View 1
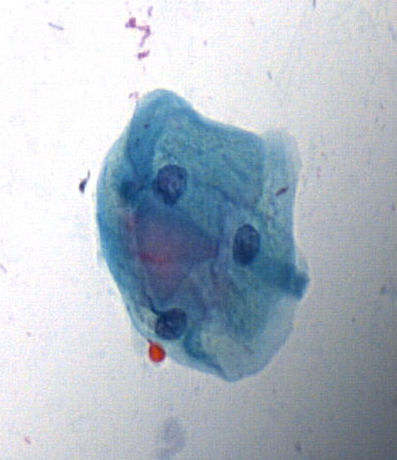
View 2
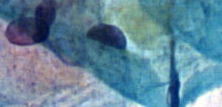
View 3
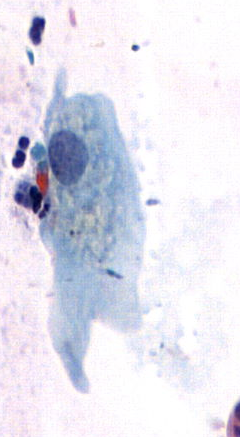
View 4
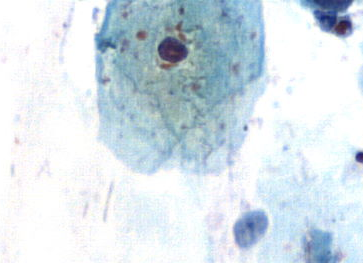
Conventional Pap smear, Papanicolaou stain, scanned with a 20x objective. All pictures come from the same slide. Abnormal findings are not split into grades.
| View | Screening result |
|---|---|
| 1 | negative for intraepithelial lesion or malignancy (NILM) |
| 2 | not suitable for evaluation |
| 3 | negative for intraepithelial lesion or malignancy (NILM) |
| 4 | negative for intraepithelial lesion or malignancy (NILM) |